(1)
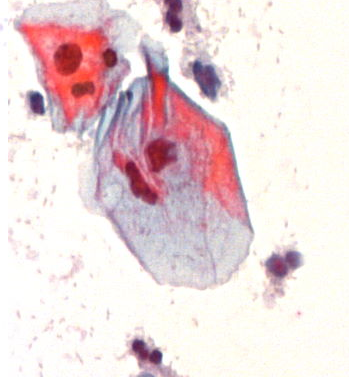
Papanicolaou-stained cervical smear.
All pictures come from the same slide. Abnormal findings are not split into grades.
Interpretation: negative for intraepithelial lesion or malignancy (NILM).
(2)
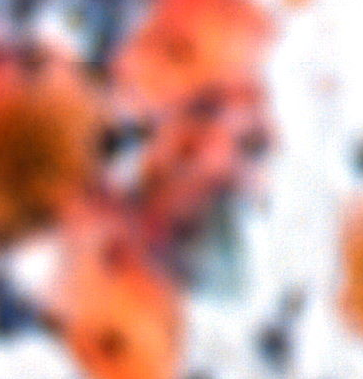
Seen here: not interpretable.
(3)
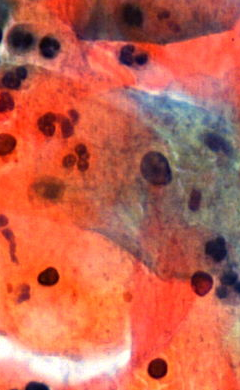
Interpretation: negative for intraepithelial lesion or malignancy (NILM).